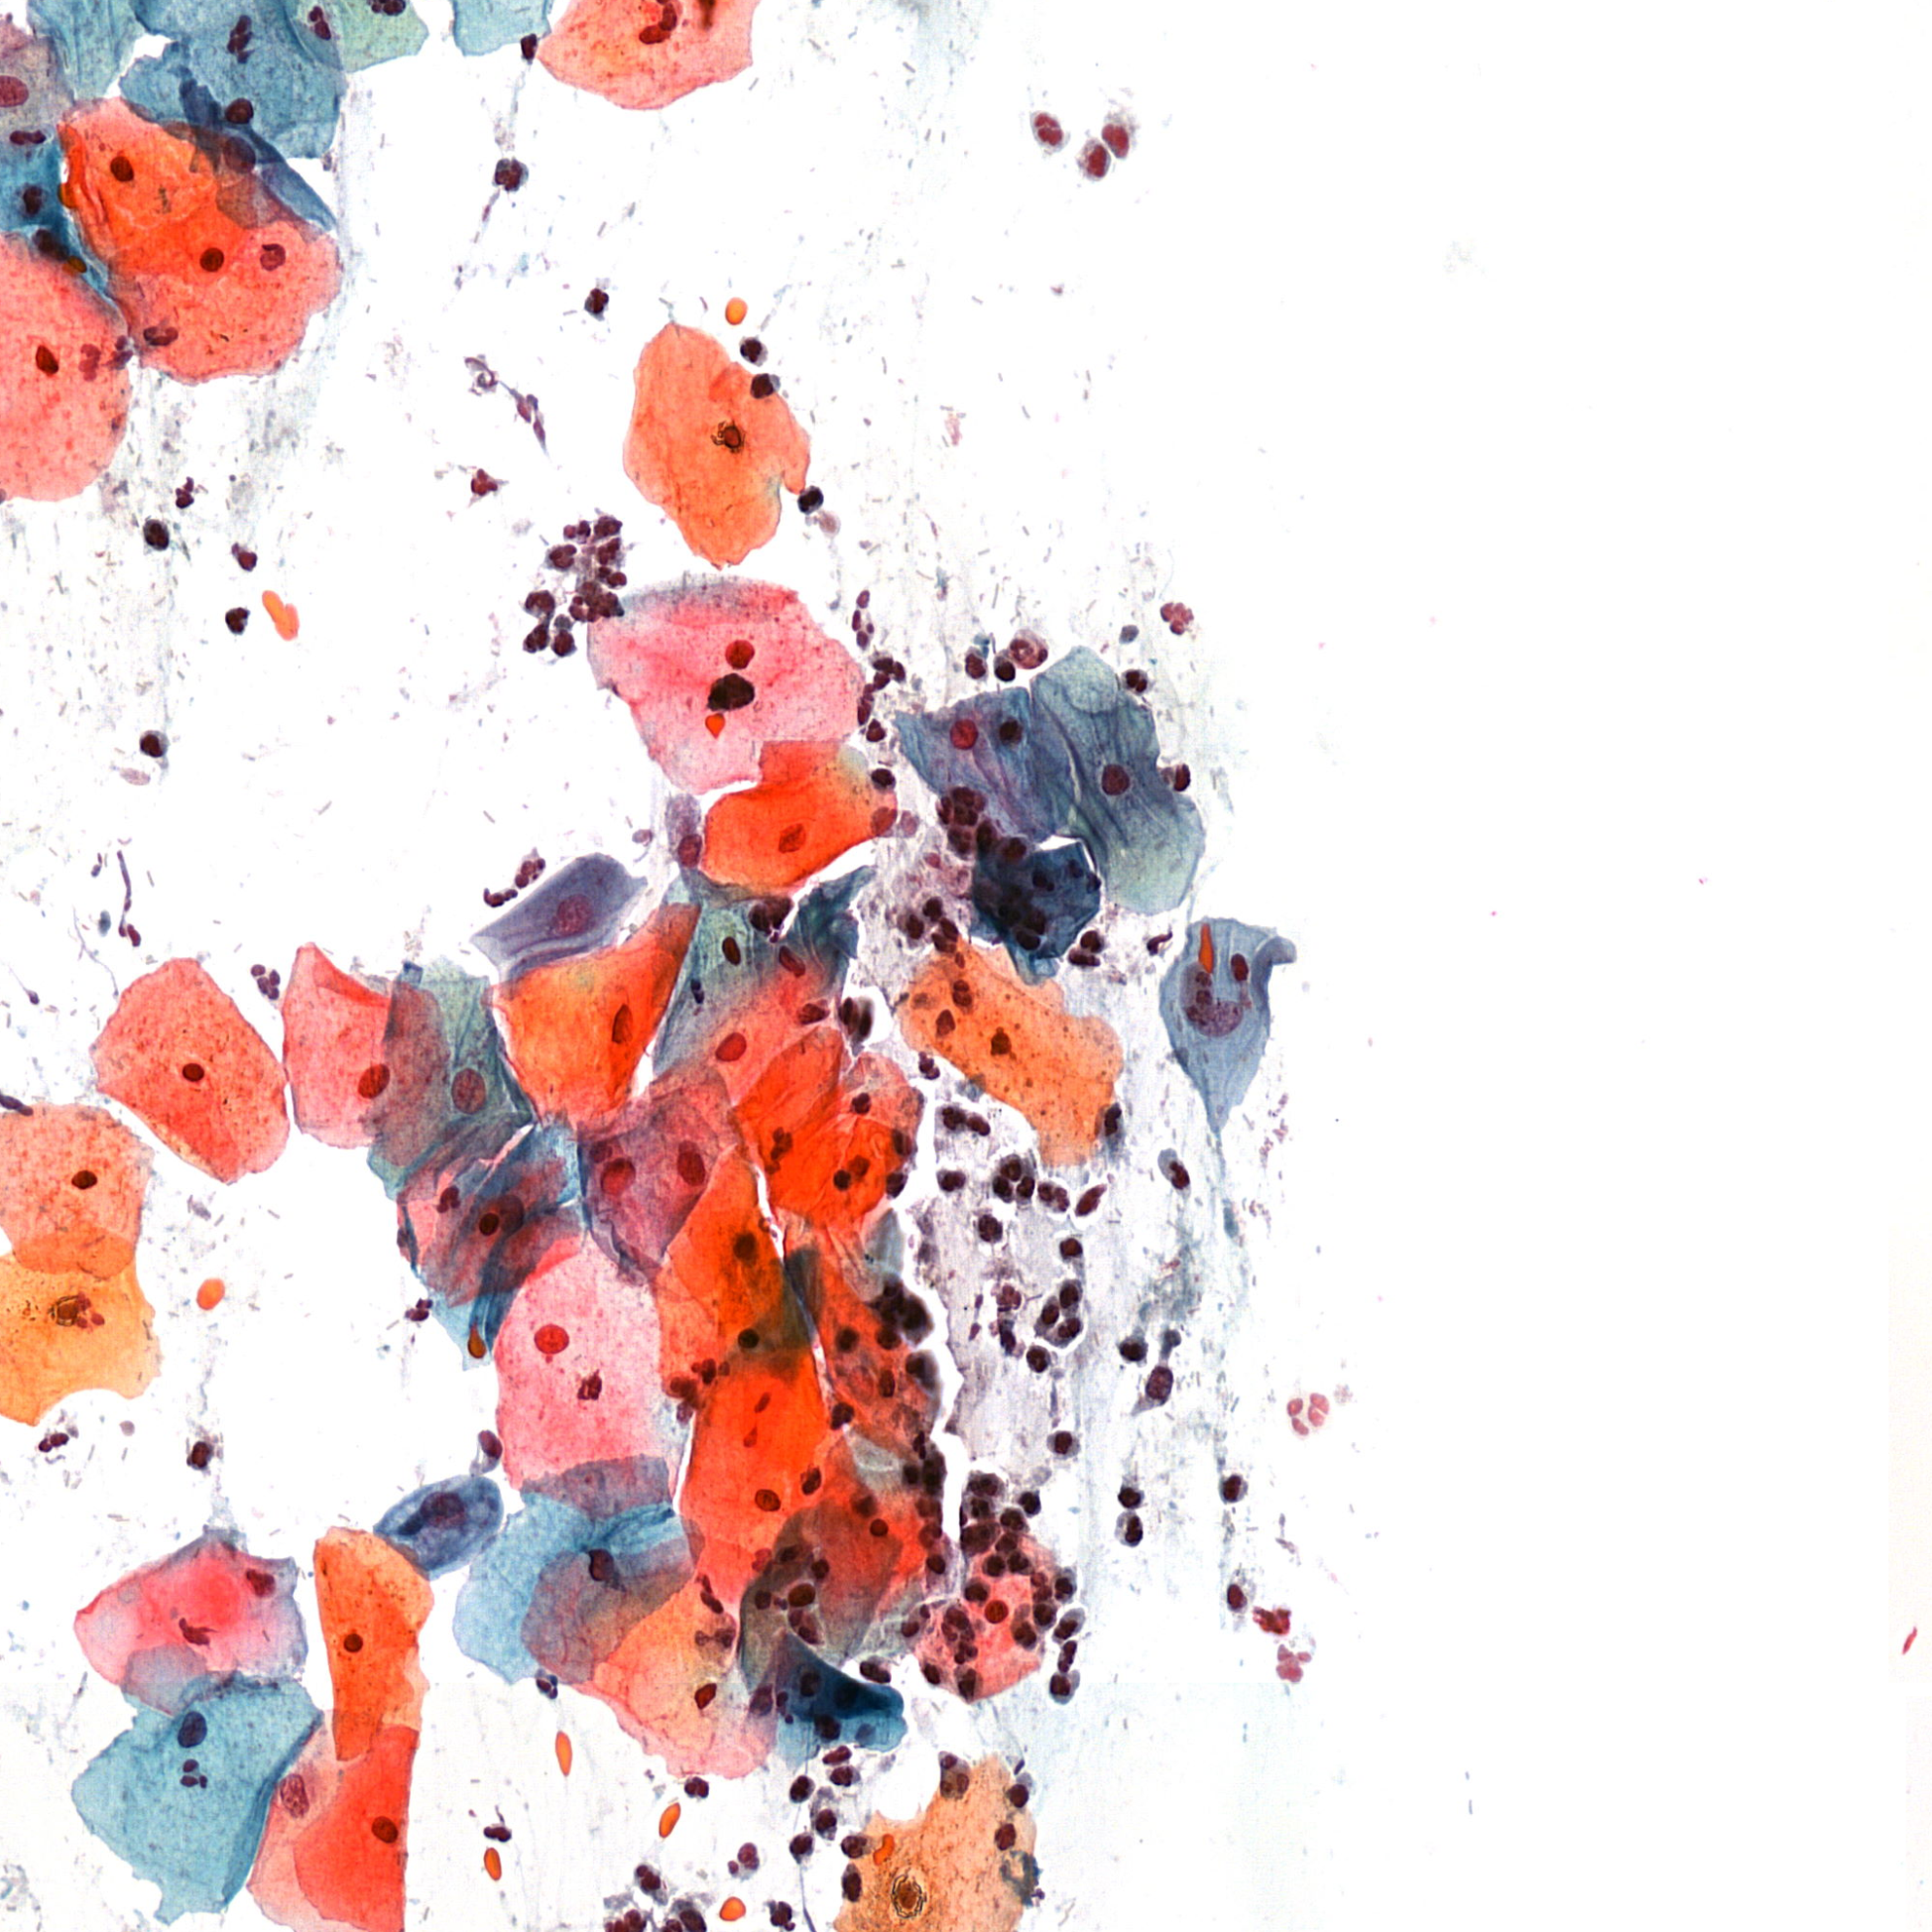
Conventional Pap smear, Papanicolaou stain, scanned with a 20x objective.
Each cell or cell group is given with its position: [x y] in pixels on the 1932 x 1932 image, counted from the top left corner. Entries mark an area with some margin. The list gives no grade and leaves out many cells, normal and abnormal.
No epithelial abnormality (NILM): [1054 784]; [561 918]; [460 1147]; [208 1690]